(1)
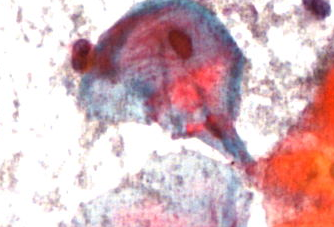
Papanicolaou-stained cervical smear.
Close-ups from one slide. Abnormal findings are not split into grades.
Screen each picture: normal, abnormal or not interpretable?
Seen here: unsuitable for assessment.
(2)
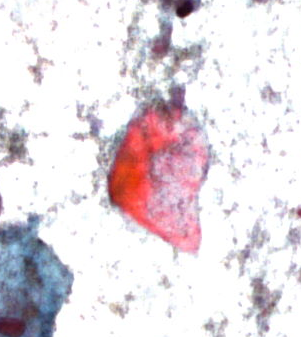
Seen here: unsuitable for assessment.
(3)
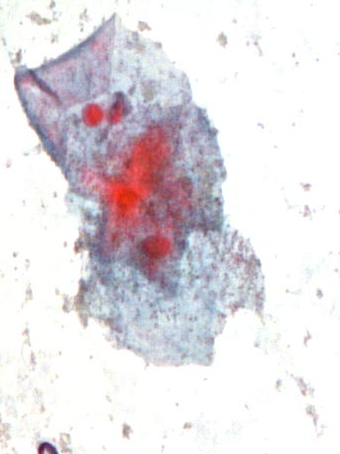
Read as no epithelial abnormality (NILM).